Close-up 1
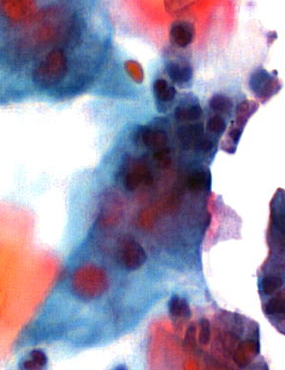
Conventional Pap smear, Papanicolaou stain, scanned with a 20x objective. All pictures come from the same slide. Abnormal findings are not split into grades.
Classified as normal cells (NILM).
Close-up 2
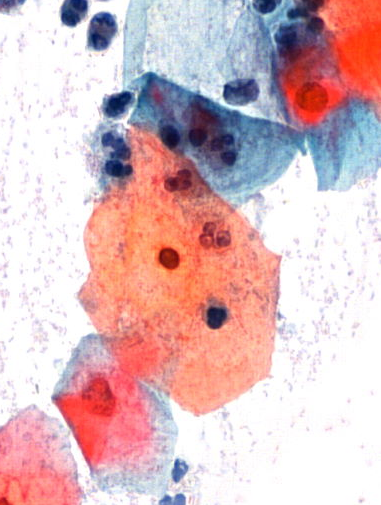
Seen here: normal cells (NILM).